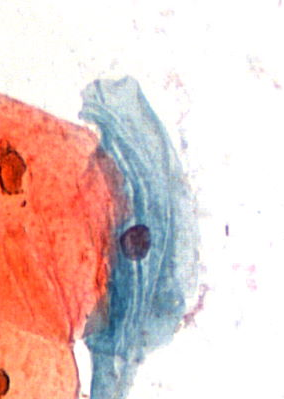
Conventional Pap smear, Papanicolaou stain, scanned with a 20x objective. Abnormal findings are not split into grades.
{"screening_result": "normal cells (NILM)"}